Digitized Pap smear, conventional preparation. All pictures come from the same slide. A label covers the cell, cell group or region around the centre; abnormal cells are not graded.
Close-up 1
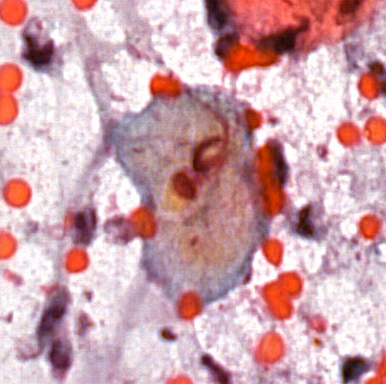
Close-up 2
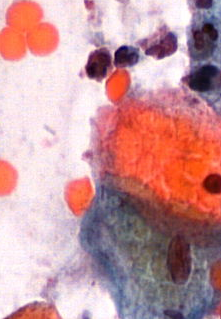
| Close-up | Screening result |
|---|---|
| 1 | normal cells (NILM) |
| 2 | normal cells (NILM) |